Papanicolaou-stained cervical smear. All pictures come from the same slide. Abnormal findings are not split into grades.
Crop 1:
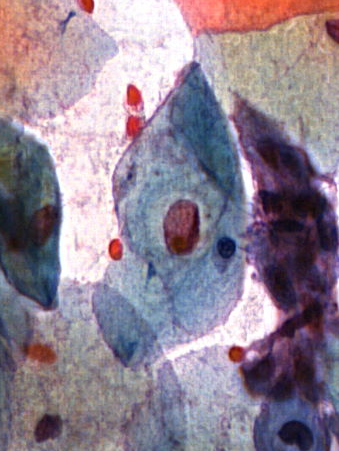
Epithelial cell abnormality.
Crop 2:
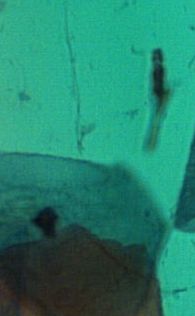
Seen here: not interpretable.
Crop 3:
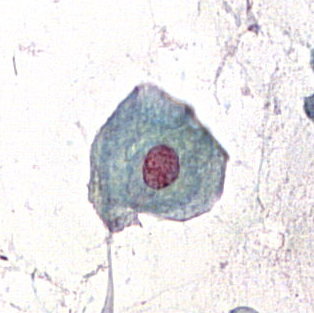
Seen here: epithelial cell abnormality.
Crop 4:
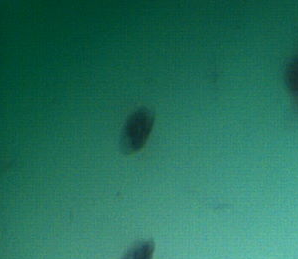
Seen here: not interpretable.
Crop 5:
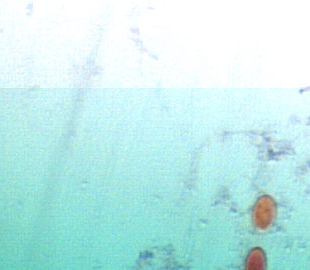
Seen here: not interpretable.